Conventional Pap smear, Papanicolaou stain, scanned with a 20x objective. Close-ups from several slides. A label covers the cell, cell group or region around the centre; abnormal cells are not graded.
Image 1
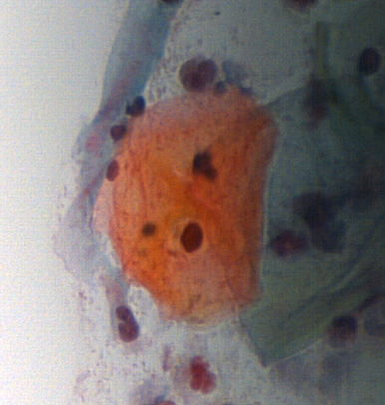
Classified as negative for intraepithelial lesion or malignancy (NILM).
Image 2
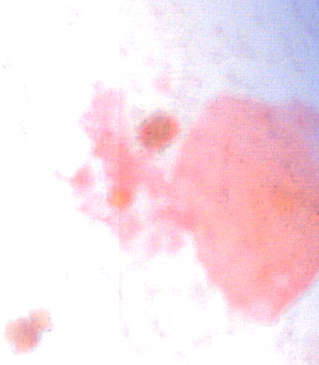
Seen here: unsuitable for assessment.
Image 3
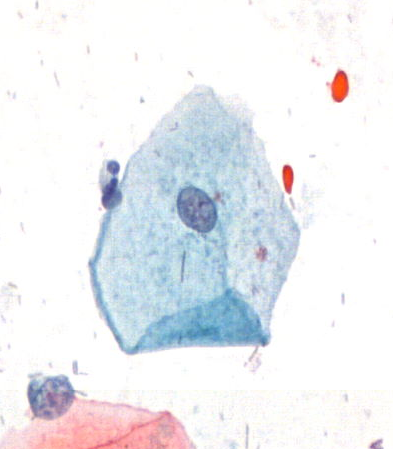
Interpretation: negative for intraepithelial lesion or malignancy (NILM).
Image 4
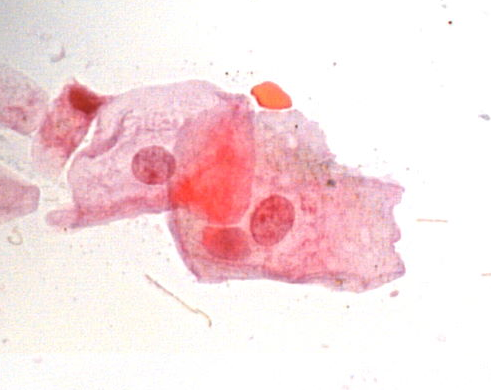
Interpretation: epithelial cell abnormality.
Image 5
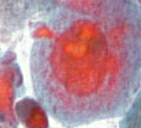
Epithelial cell abnormality.